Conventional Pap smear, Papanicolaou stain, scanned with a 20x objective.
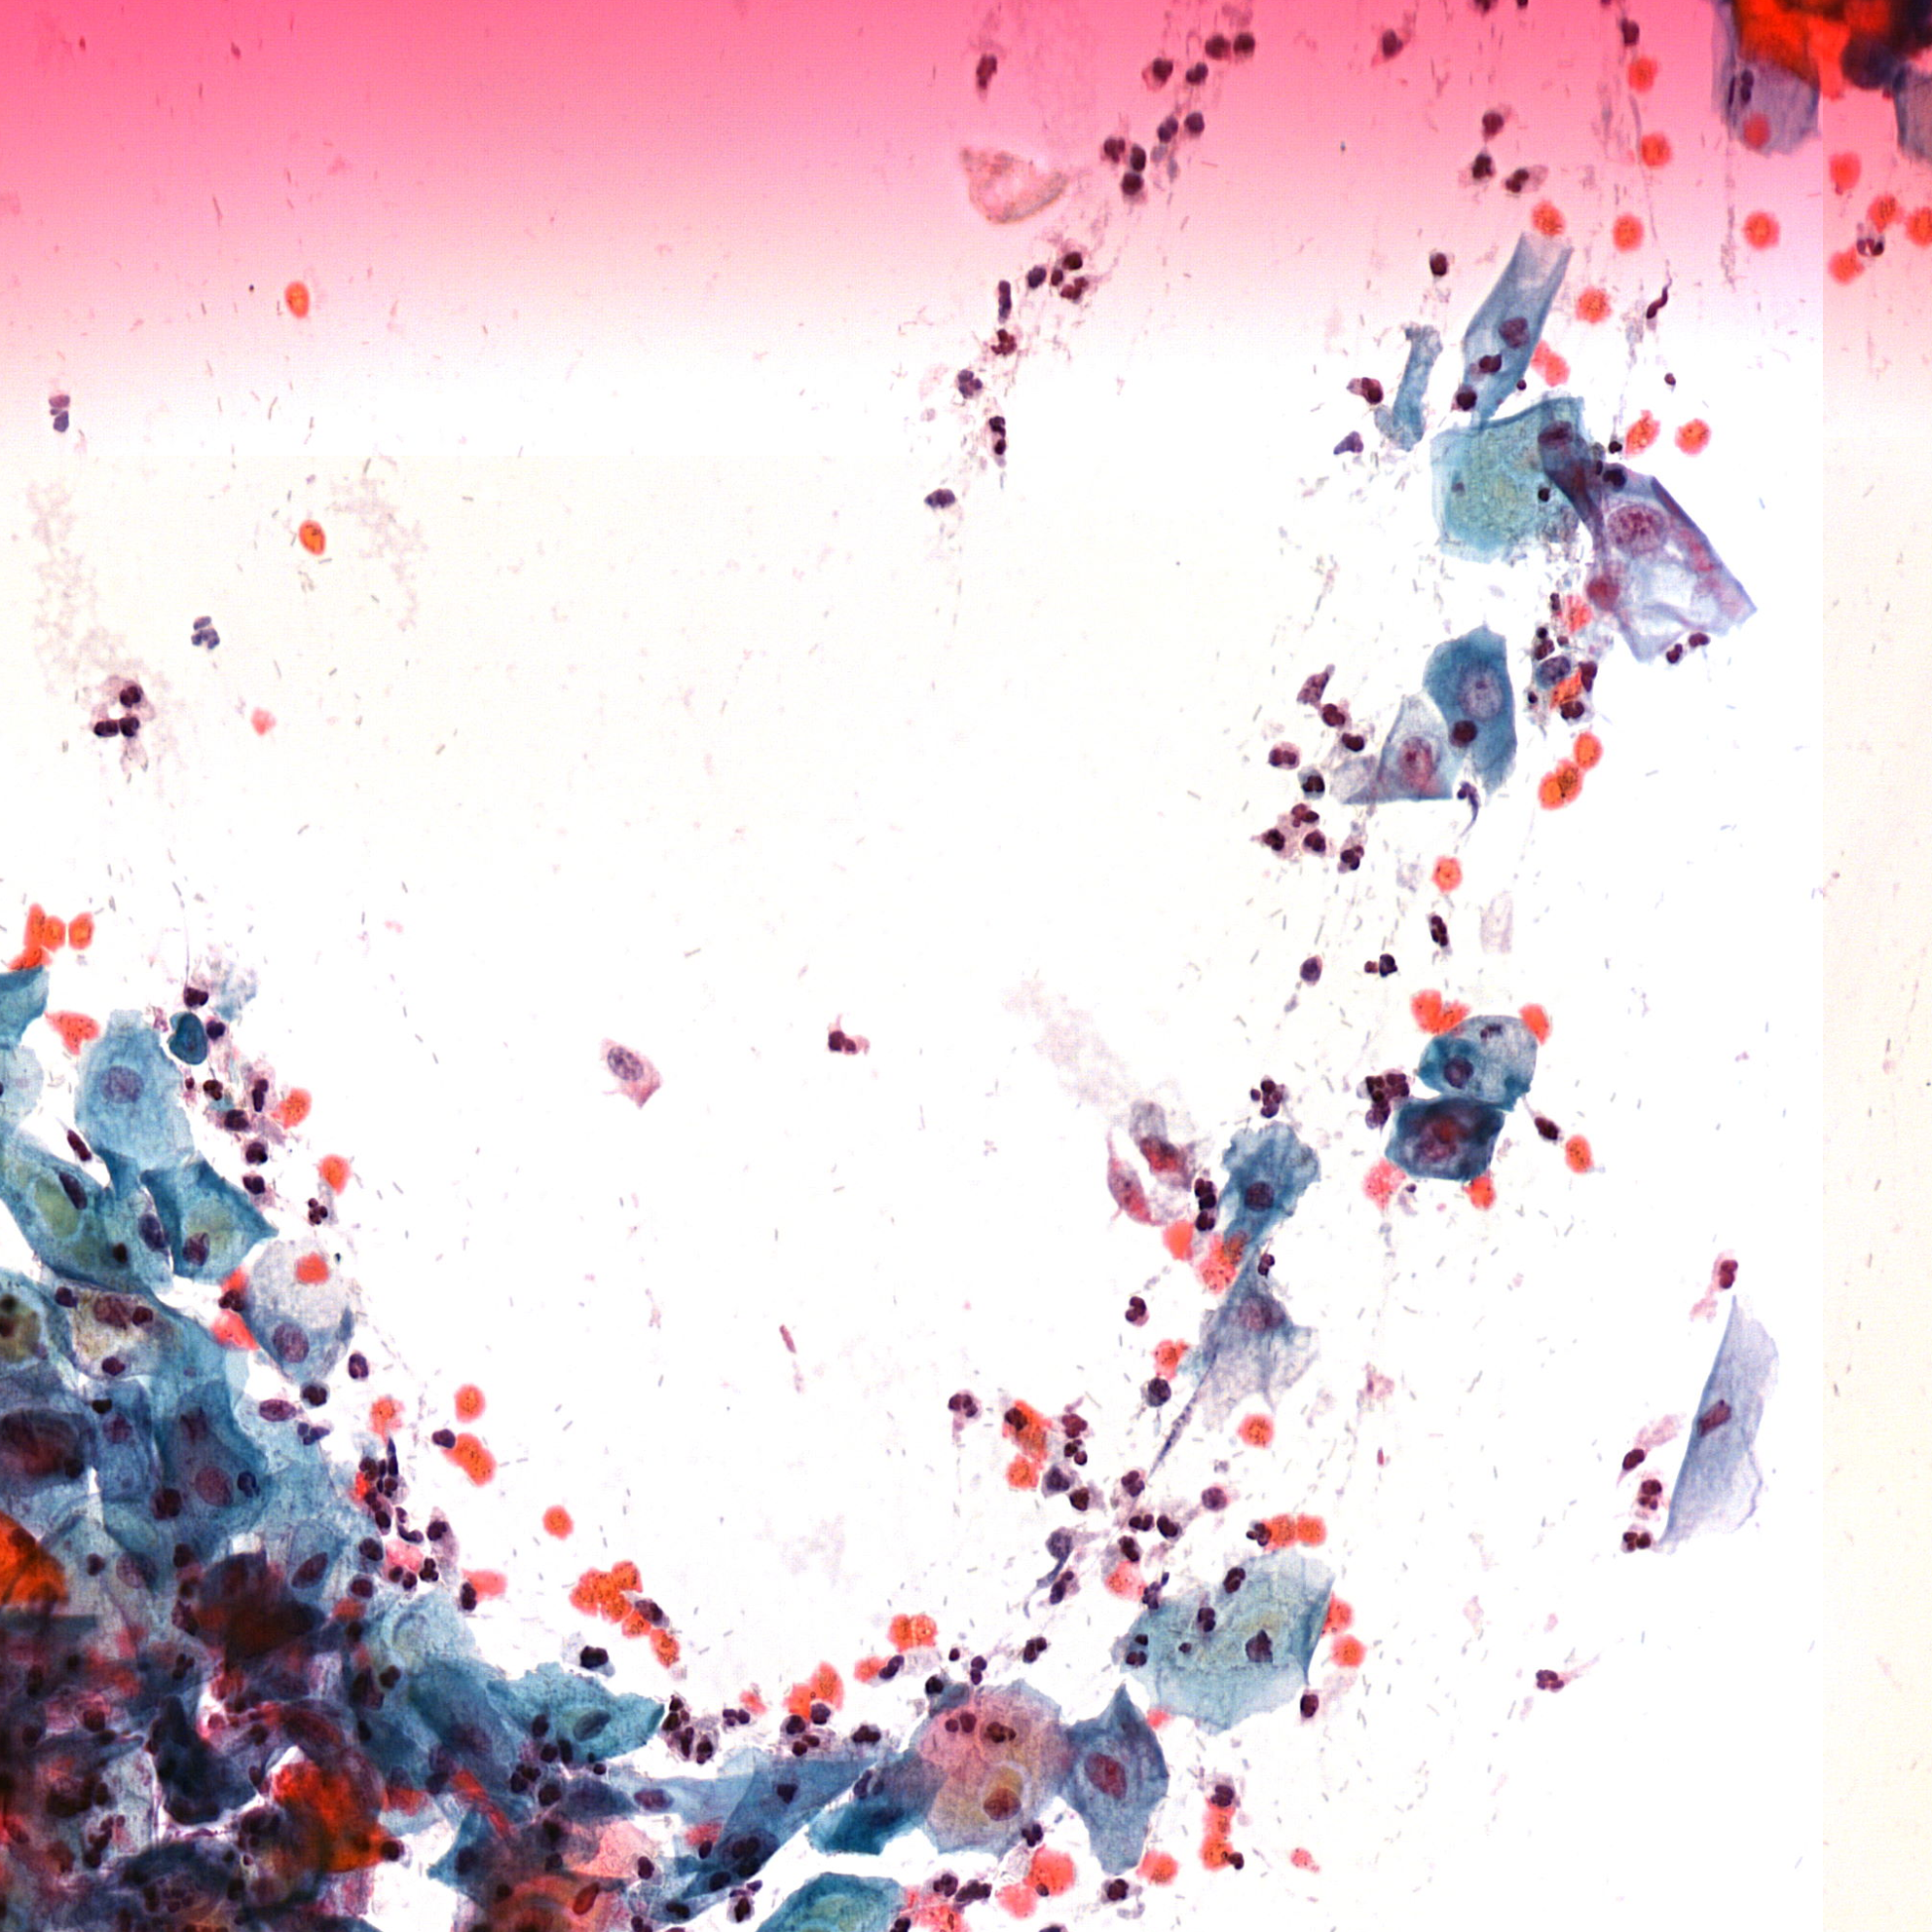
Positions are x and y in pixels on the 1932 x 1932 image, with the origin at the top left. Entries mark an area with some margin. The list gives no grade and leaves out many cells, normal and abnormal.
1. Normal cells (NILM): x=1442, y=715
2. Normal cells (NILM): x=1465, y=1098
3. Normal cells (NILM): x=1725, y=1417
4. Normal cells (NILM): x=208, y=1441
5. Normal cells (NILM): x=1226, y=1645
6. Normal cells (NILM): x=530, y=1729
7. Normal cells (NILM): x=723, y=1859